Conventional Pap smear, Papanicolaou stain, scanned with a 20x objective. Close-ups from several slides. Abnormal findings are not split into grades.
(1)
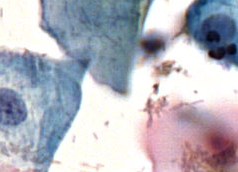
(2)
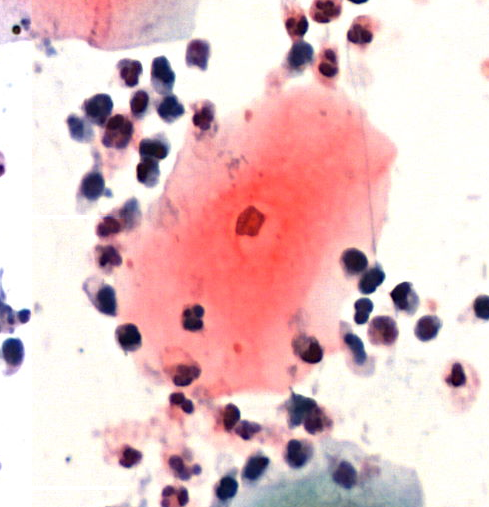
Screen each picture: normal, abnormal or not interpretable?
Image 1: not interpretable
Image 2: normal cells (NILM)